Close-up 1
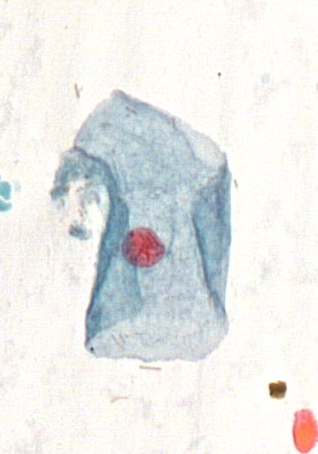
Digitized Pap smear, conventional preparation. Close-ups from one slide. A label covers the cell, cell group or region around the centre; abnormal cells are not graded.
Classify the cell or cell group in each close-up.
Read as no epithelial abnormality (NILM).
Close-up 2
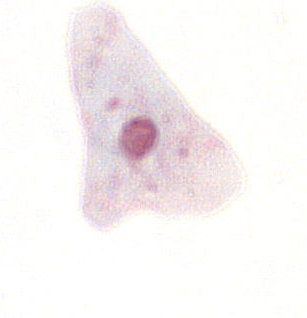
Seen here: no epithelial abnormality (NILM).
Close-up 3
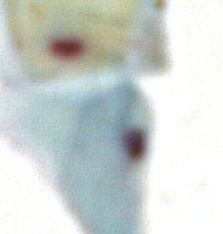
Classified as not interpretable.
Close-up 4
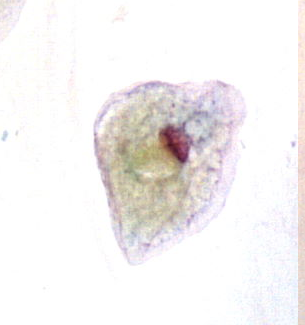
Classified as no epithelial abnormality (NILM).